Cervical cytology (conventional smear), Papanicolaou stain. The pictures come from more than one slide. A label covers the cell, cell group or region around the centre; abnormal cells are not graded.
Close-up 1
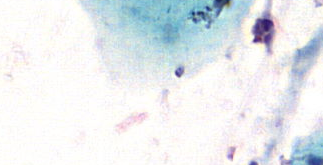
{"screening_result": "not interpretable"}
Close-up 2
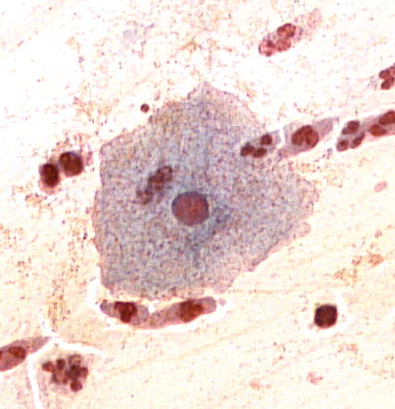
{"screening_result": "normal cells (NILM)"}
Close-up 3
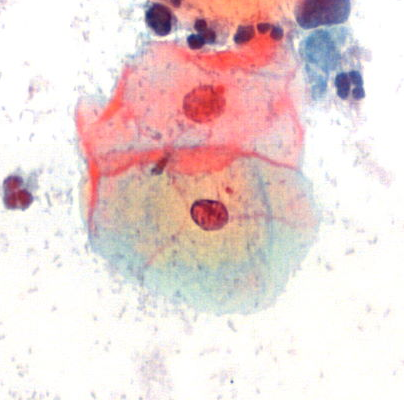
{"screening_result": "normal cells (NILM)"}
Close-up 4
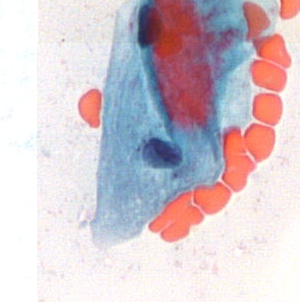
{"screening_result": "normal cells (NILM)"}
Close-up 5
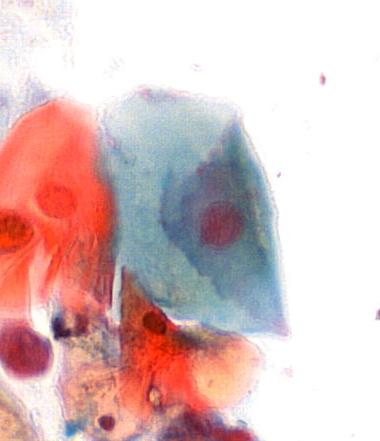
{"screening_result": "normal cells (NILM)"}